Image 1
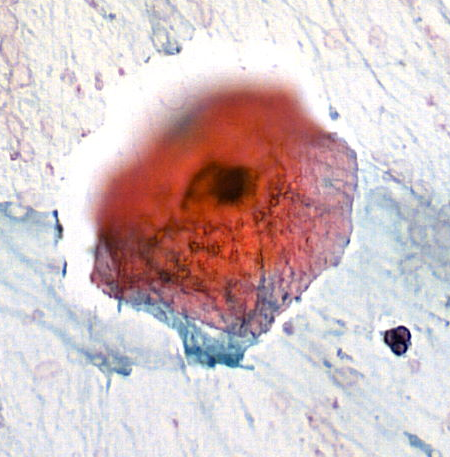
Papanicolaou-stained cervical smear.
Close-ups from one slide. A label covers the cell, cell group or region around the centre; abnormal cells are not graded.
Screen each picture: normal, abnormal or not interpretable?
Classified as not suitable for evaluation.
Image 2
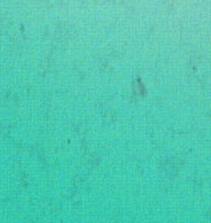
Not suitable for evaluation.
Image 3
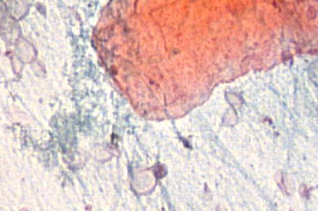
Classified as not suitable for evaluation.
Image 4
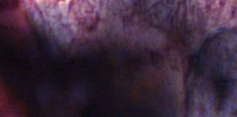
Read as not suitable for evaluation.
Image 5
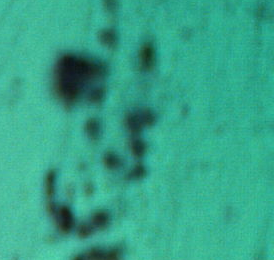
Read as not suitable for evaluation.
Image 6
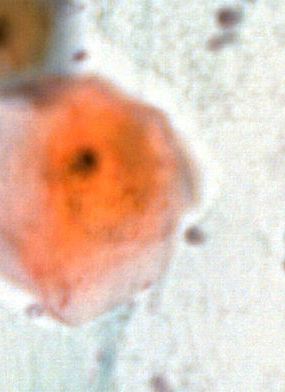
Classified as not suitable for evaluation.
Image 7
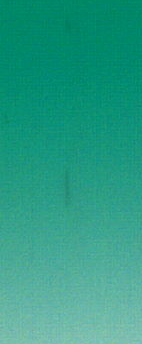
Classified as not suitable for evaluation.
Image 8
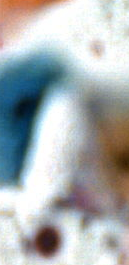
Not suitable for evaluation.